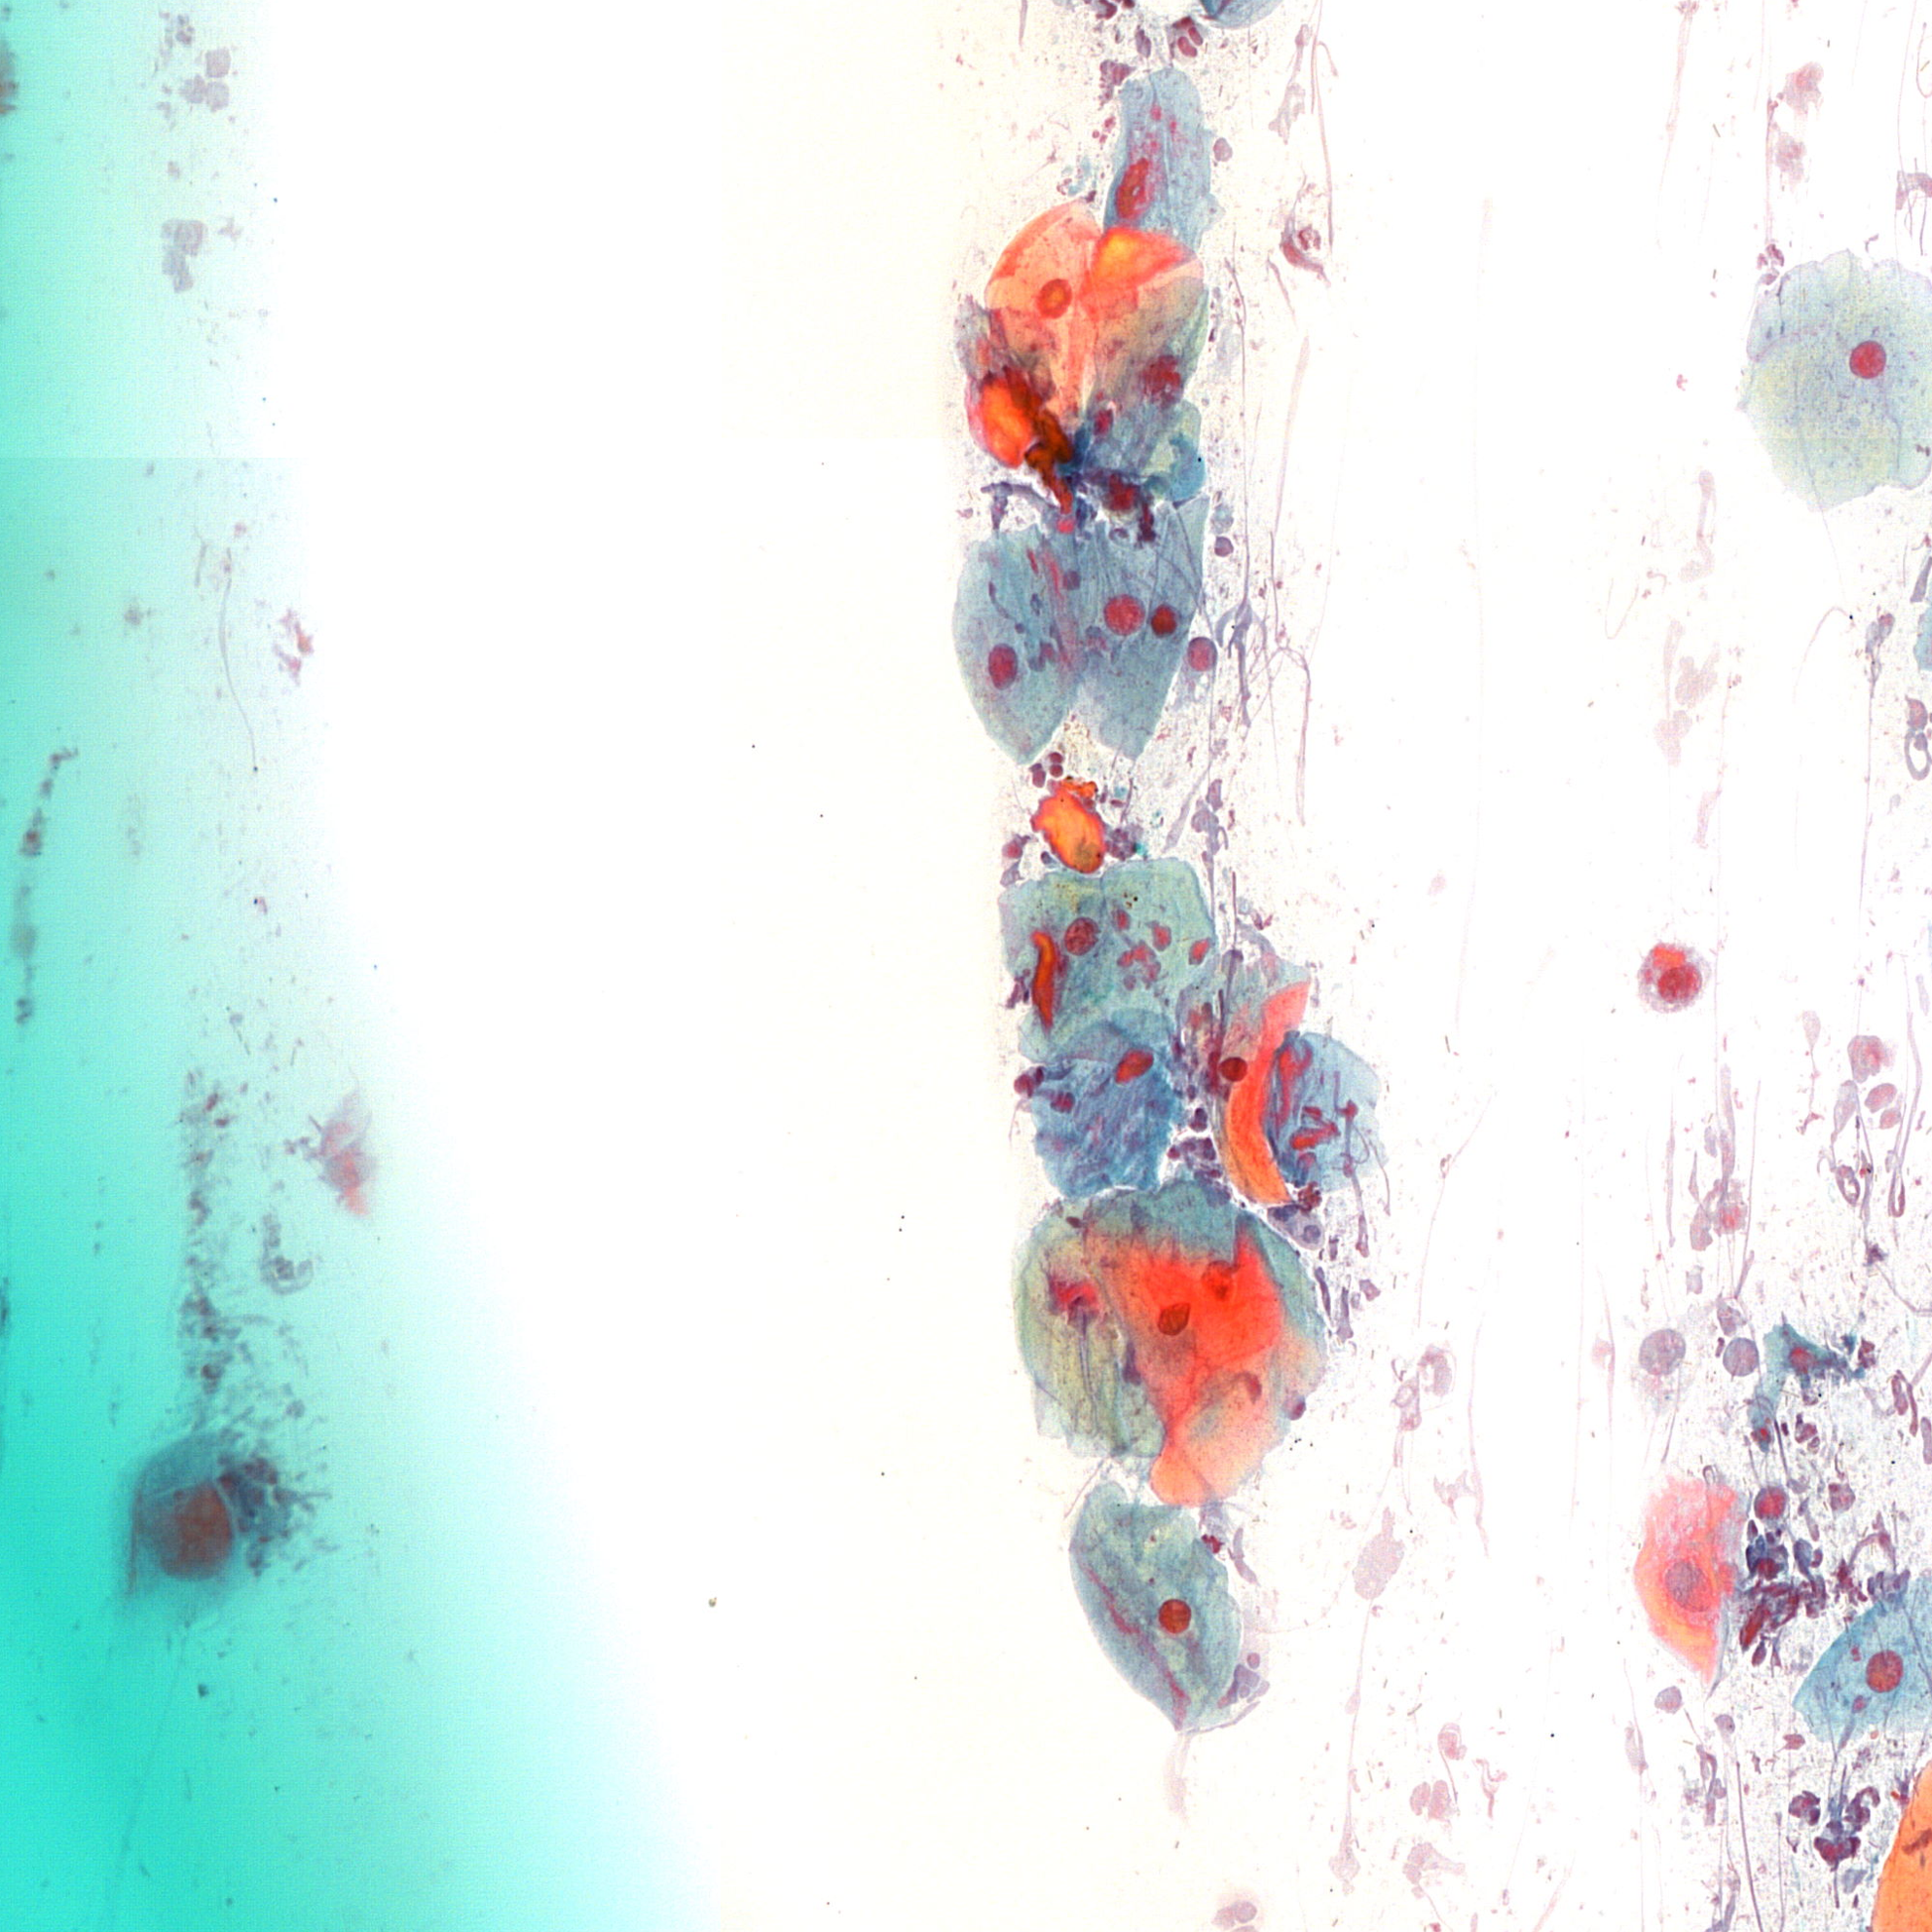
Conventional Pap smear, Papanicolaou stain, scanned with a 20x objective.
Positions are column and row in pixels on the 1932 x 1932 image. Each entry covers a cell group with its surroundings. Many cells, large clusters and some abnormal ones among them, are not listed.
1. Normal, NILM: column 1082, row 629
2. Normal, NILM: column 1319, row 1116
3. Normal, NILM: column 1161, row 1608
4. Normal, NILM: column 1871, row 1654